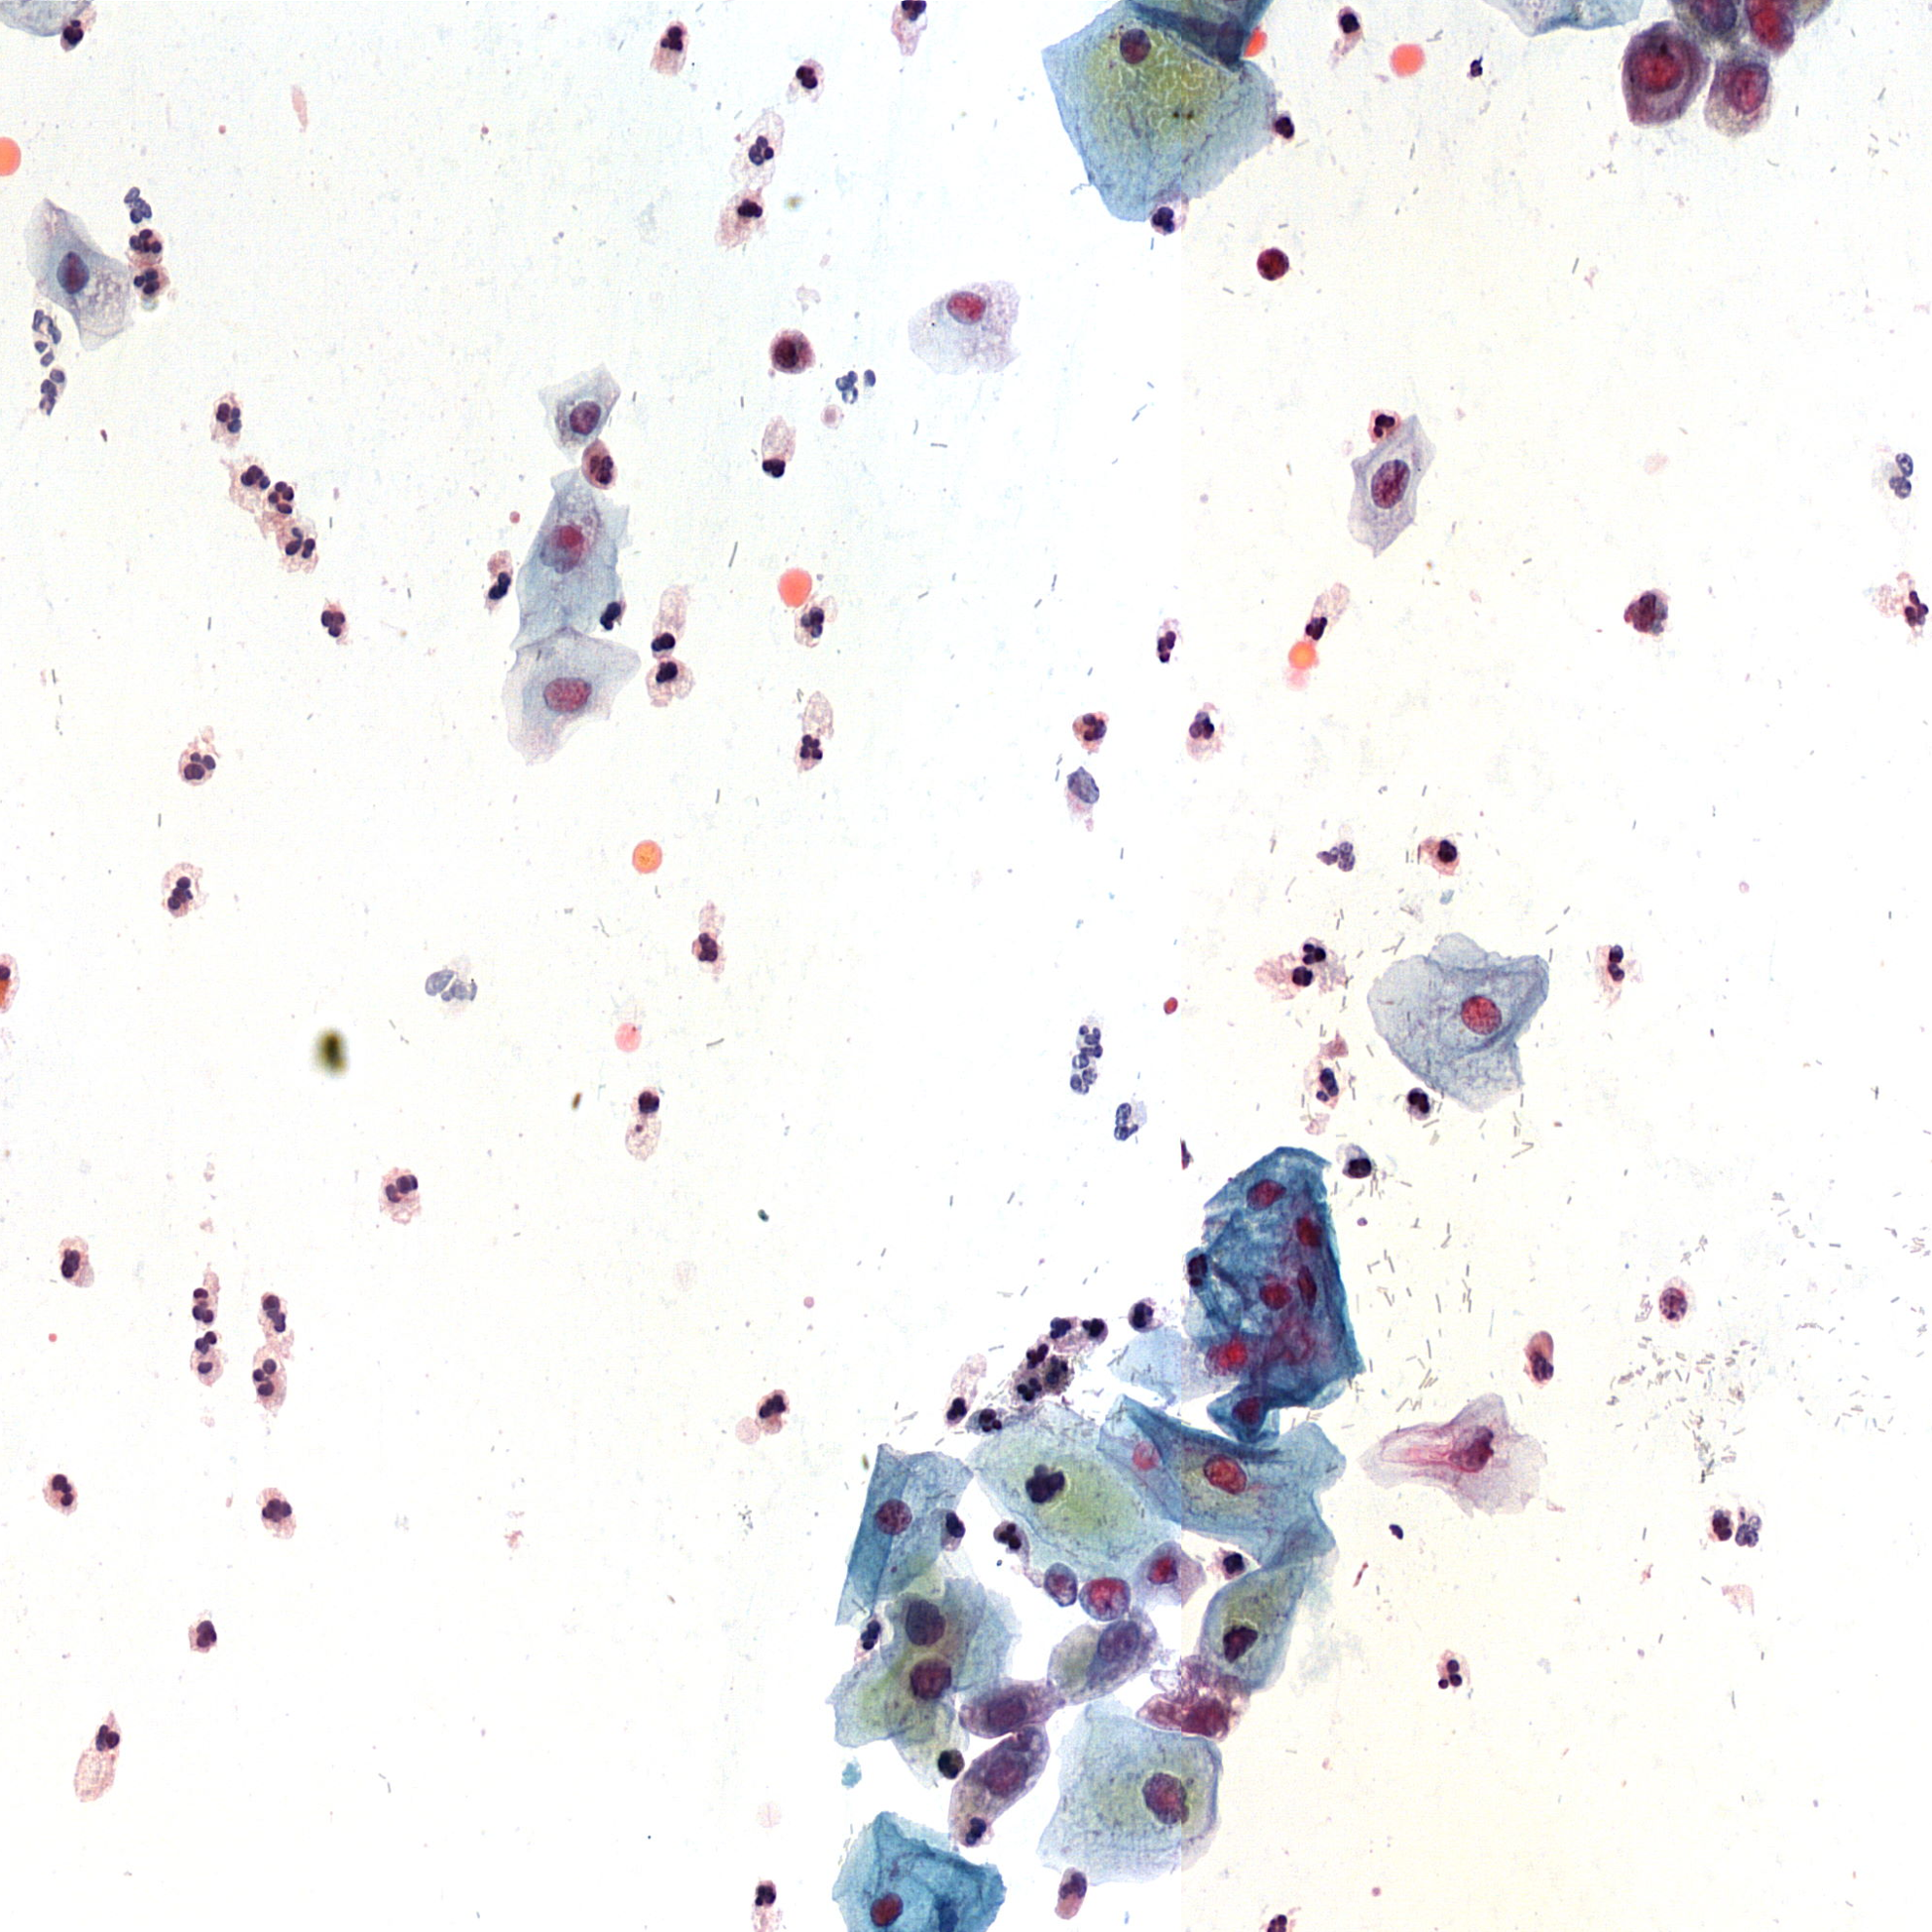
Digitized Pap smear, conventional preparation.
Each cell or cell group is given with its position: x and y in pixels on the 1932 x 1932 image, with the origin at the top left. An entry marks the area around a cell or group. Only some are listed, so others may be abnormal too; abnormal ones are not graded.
Abnormal cells (epithelial cell abnormality): x=1593, y=10; x=1449, y=1458
No epithelial abnormality (NILM): x=1468, y=1022
Not suitable for evaluation: x=1159, y=147; x=1024, y=1511